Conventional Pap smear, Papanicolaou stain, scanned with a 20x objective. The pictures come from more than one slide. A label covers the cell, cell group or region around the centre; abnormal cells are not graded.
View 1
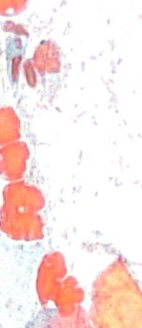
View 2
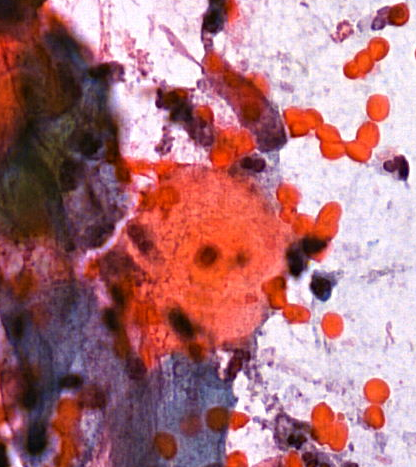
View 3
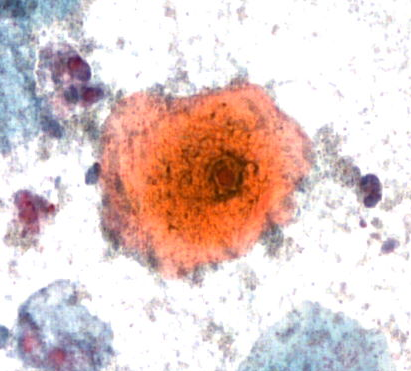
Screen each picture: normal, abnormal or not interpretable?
View 1: unsuitable for assessment
View 2: negative for intraepithelial lesion or malignancy (NILM)
View 3: unsuitable for assessment